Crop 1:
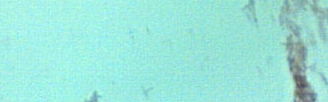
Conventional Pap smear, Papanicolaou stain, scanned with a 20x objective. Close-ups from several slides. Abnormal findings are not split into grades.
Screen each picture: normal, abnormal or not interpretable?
Seen here: unsuitable for assessment.
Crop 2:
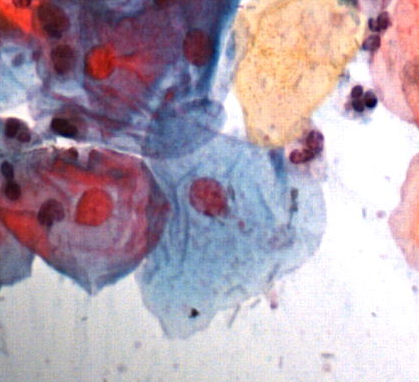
Classified as normal, NILM.
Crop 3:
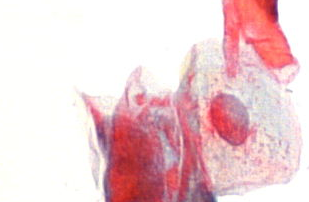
Read as abnormal cells (epithelial cell abnormality).
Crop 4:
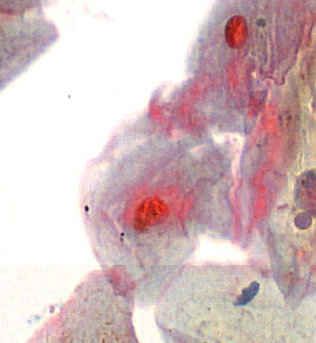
Interpretation: unsuitable for assessment.
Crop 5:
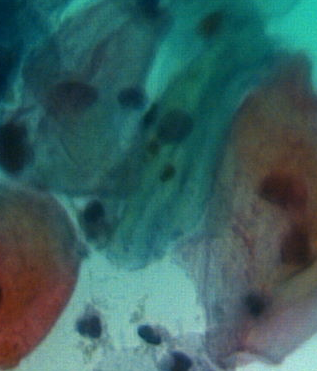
Read as normal, NILM.